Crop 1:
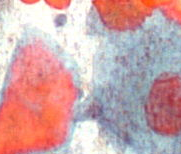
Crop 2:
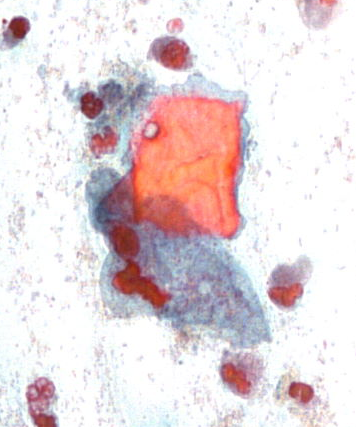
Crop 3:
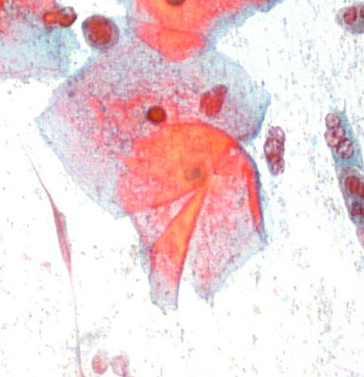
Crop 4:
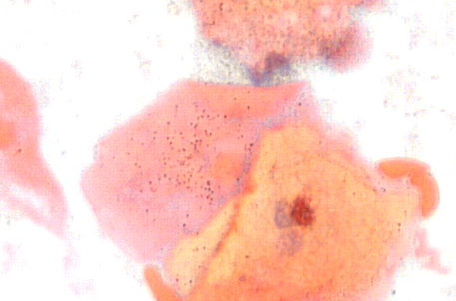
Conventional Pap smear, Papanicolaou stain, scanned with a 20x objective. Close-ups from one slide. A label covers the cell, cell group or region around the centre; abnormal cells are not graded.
Crop 1: not interpretable
Crop 2: not interpretable
Crop 3: negative for intraepithelial lesion or malignancy (NILM)
Crop 4: not interpretable